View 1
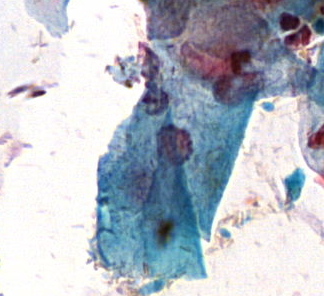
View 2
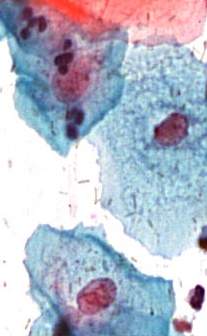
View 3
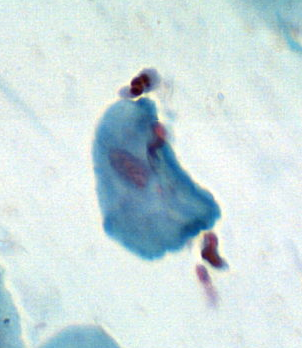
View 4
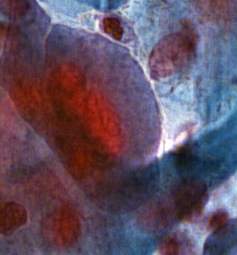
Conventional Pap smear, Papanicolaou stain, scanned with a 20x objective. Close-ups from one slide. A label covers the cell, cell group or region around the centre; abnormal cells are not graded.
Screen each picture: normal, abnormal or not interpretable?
View 1: negative for intraepithelial lesion or malignancy (NILM)
View 2: negative for intraepithelial lesion or malignancy (NILM)
View 3: negative for intraepithelial lesion or malignancy (NILM)
View 4: epithelial cell abnormality